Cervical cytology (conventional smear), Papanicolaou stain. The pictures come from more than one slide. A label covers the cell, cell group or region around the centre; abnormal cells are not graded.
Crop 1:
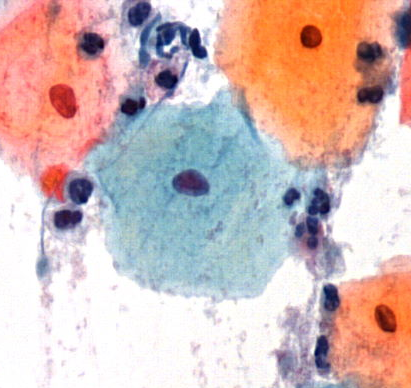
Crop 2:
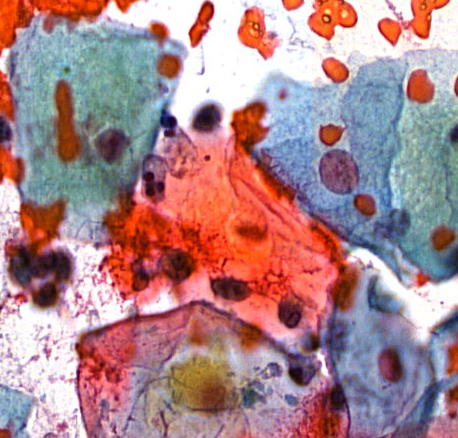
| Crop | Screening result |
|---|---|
| 1 | normal, NILM |
| 2 | normal, NILM |